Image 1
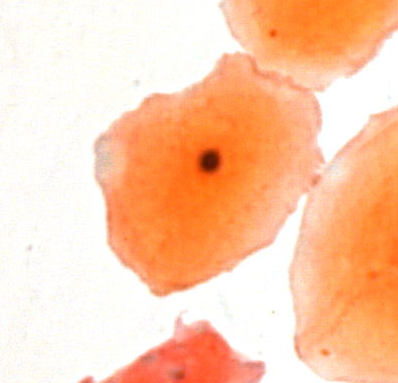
Conventional Pap smear, Papanicolaou stain, scanned with a 20x objective.
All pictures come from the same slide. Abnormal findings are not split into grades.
Read as normal cells (NILM).
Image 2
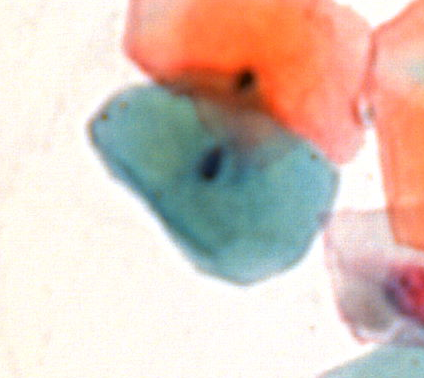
Classified as normal cells (NILM).
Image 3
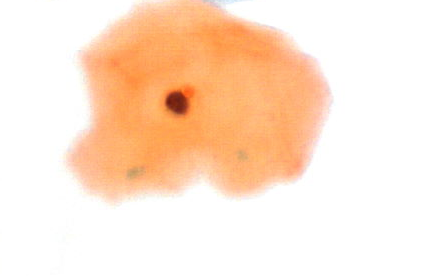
Interpretation: normal cells (NILM).